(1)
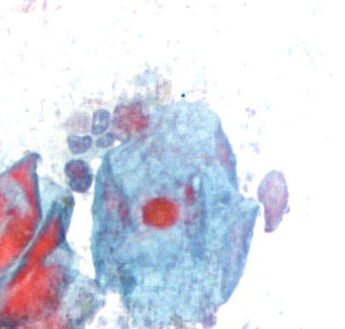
Conventional Pap smear, Papanicolaou stain, scanned with a 20x objective.
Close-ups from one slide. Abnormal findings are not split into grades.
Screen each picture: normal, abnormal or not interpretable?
Interpretation: no epithelial abnormality (NILM).
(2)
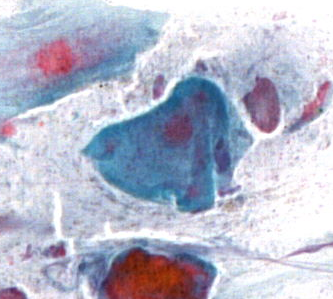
No epithelial abnormality (NILM).
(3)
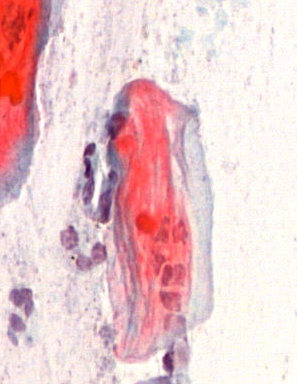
Interpretation: no epithelial abnormality (NILM).
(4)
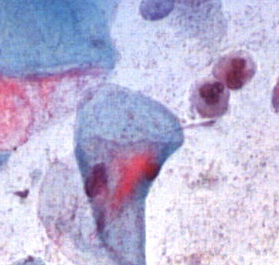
Seen here: no epithelial abnormality (NILM).
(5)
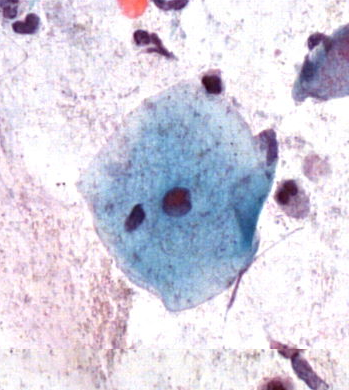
No epithelial abnormality (NILM).
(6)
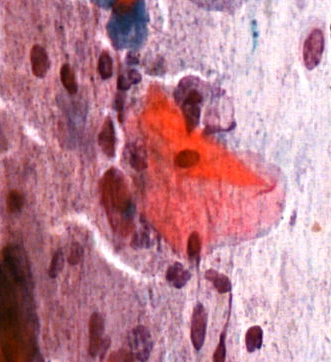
Classified as no epithelial abnormality (NILM).
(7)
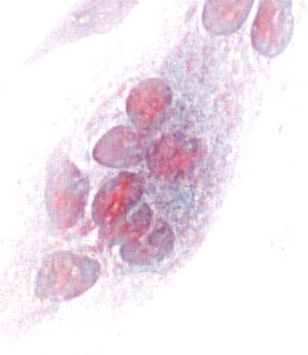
Abnormal cells (epithelial cell abnormality).
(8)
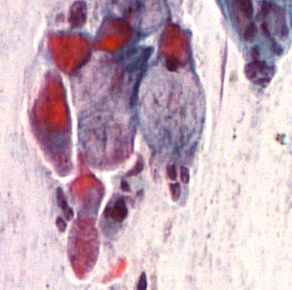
Read as no epithelial abnormality (NILM).